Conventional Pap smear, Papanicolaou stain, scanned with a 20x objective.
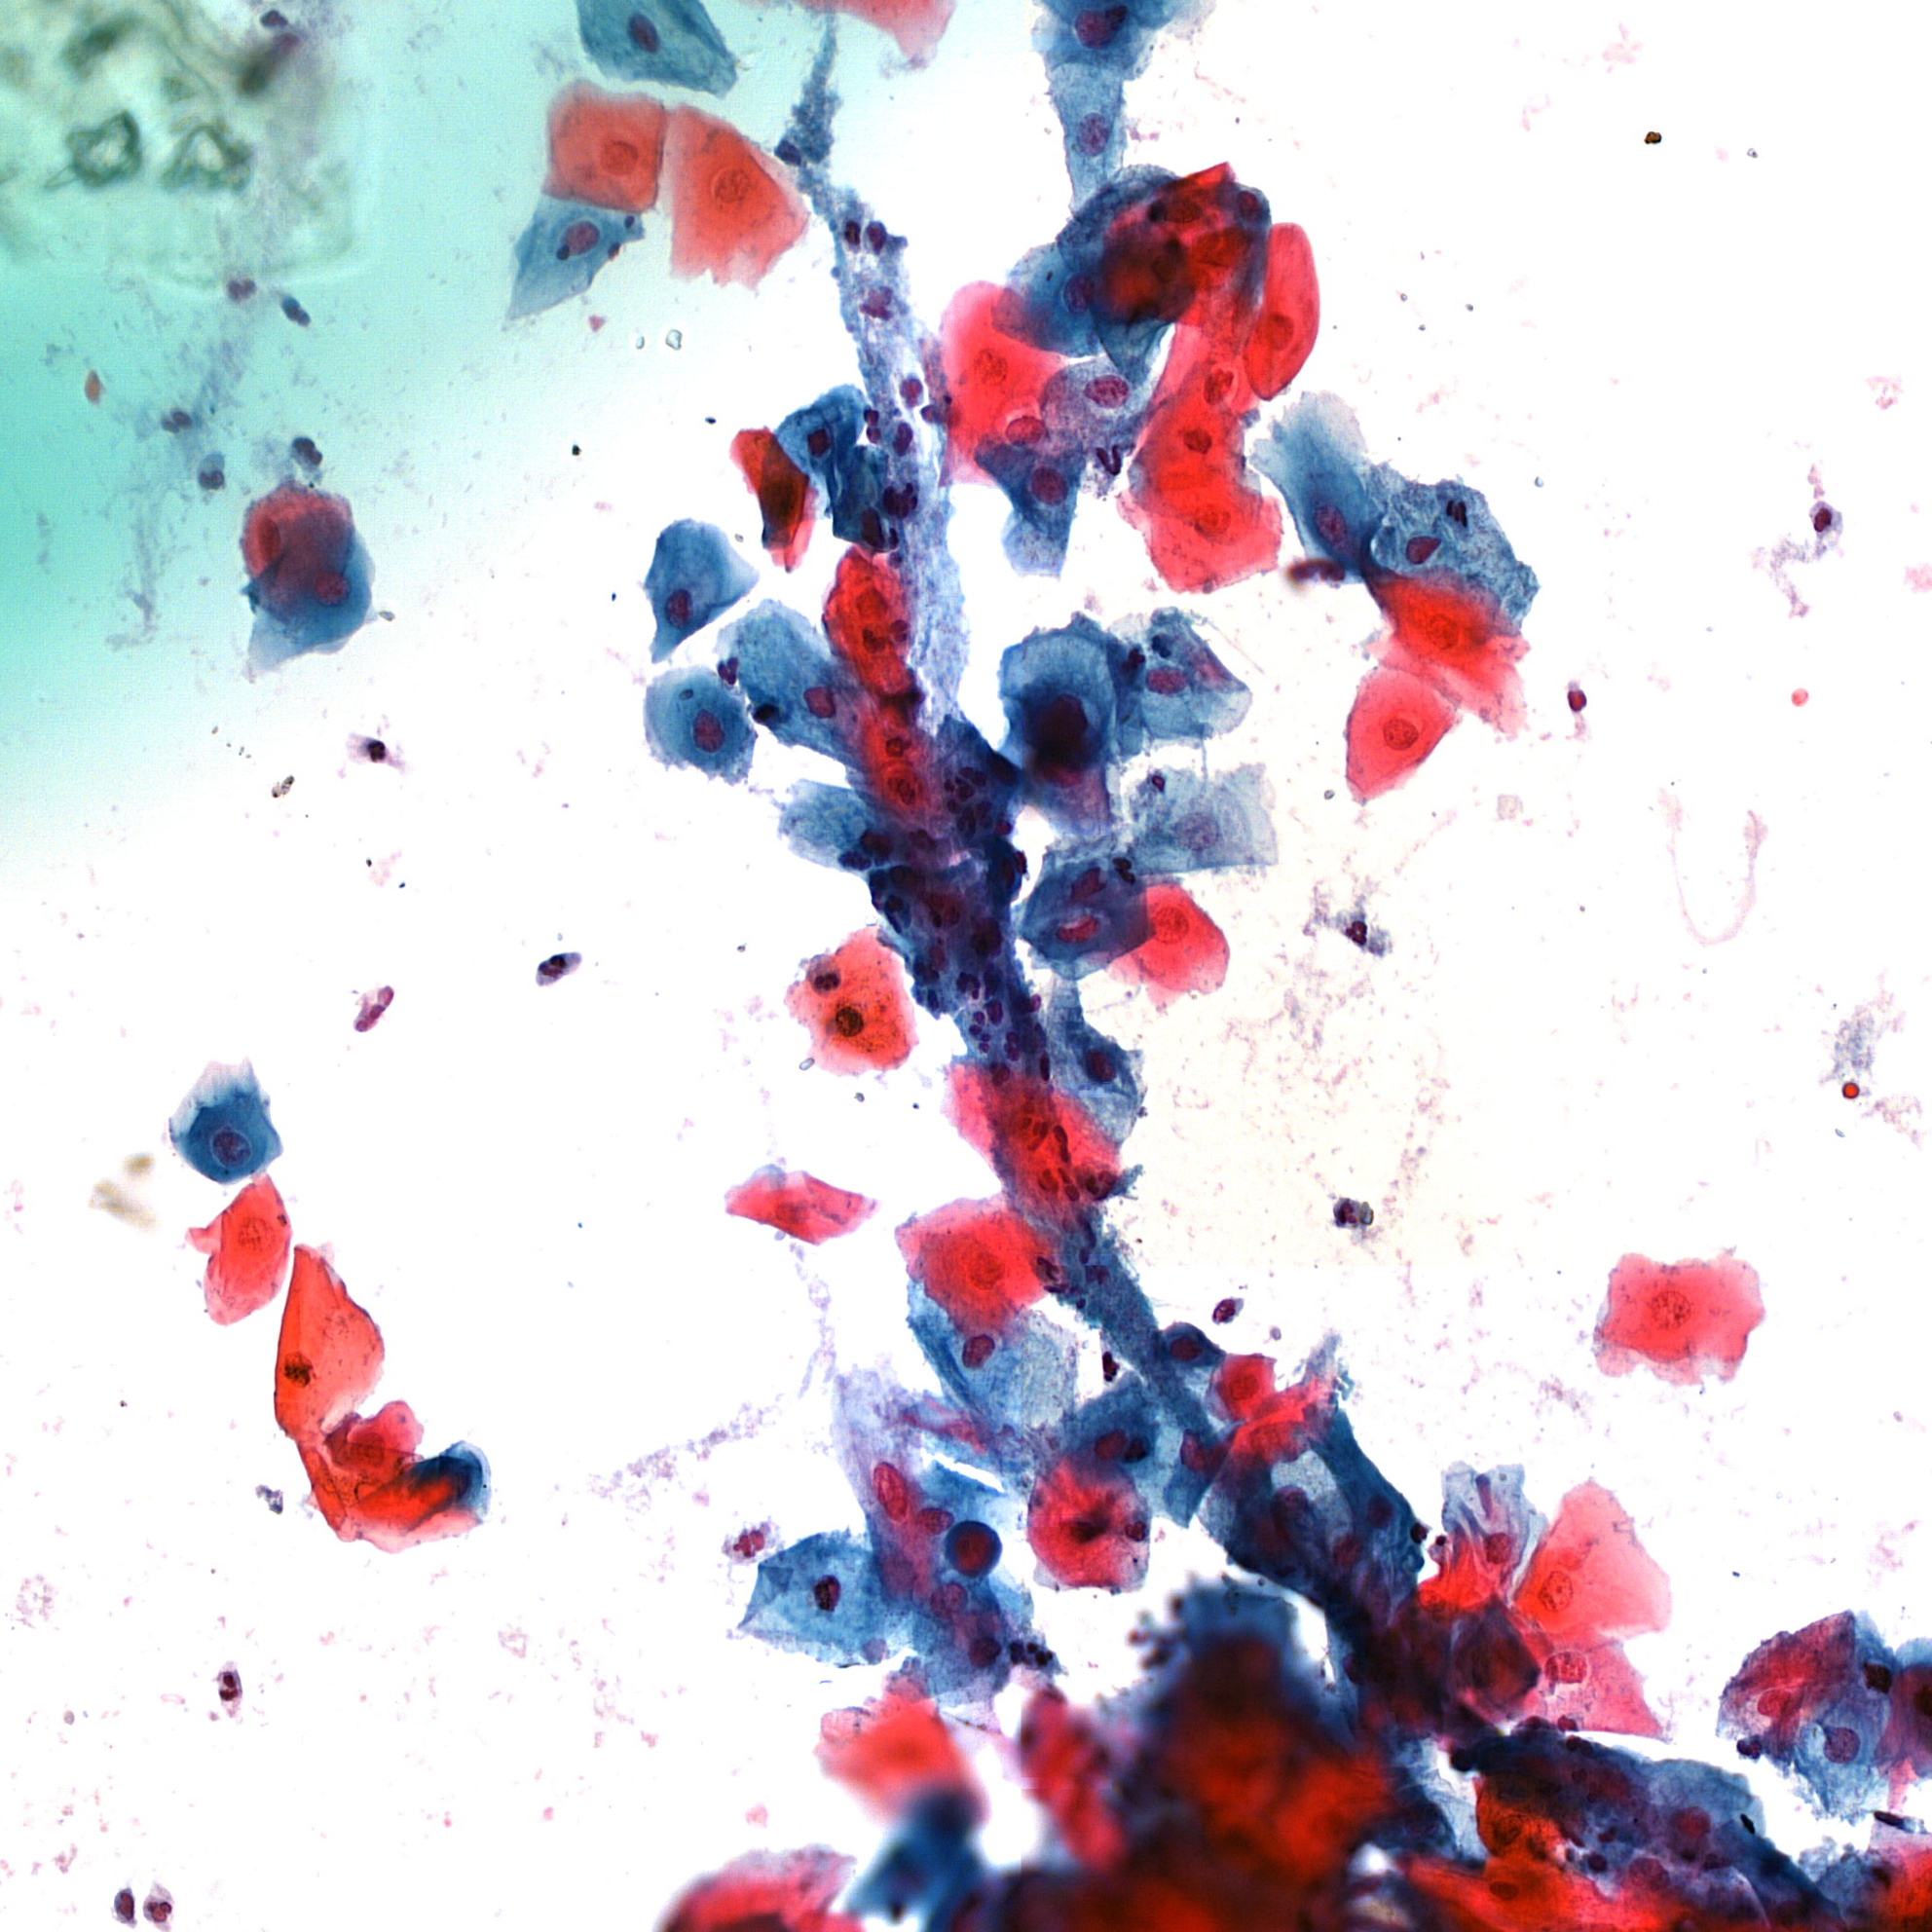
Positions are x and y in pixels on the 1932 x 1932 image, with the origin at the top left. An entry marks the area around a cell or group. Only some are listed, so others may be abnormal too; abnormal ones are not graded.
- x=651, y=39: normal cells (NILM)
- x=1398, y=524: normal cells (NILM)
- x=306, y=569: normal cells (NILM)
- x=695, y=578: normal cells (NILM)
- x=1203, y=824: normal cells (NILM)
- x=1049, y=1106: normal cells (NILM)
- x=227, y=1128: normal cells (NILM)
- x=944, y=1225: normal cells (NILM)
- x=997, y=1350: normal cells (NILM)
- x=1593, y=1547: normal cells (NILM)
- x=1624, y=1587: normal cells (NILM)
- x=1802, y=1709: normal cells (NILM)
- x=1658, y=1836: normal cells (NILM)